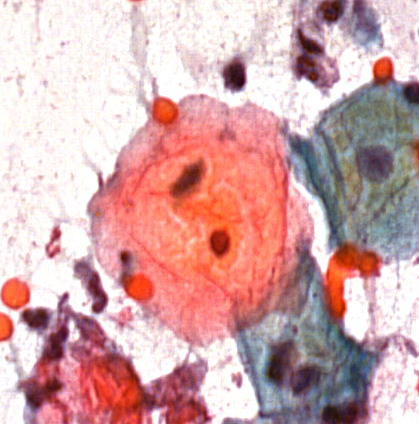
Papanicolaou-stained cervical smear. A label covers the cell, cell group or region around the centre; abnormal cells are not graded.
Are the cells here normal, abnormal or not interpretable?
Interpretation: negative for intraepithelial lesion or malignancy (NILM).